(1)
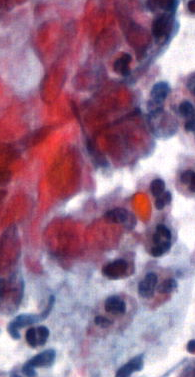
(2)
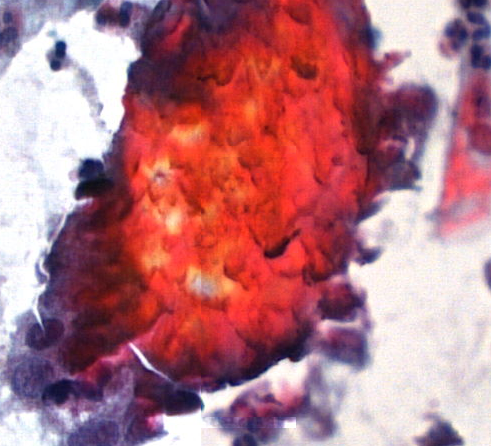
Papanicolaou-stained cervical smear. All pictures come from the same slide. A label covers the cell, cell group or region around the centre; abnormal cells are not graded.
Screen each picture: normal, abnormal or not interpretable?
Image 1: abnormal epithelial cells
Image 2: not interpretable